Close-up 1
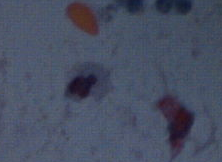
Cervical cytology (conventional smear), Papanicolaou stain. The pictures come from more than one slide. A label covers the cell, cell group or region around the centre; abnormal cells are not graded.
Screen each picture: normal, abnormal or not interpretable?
Interpretation: not interpretable.
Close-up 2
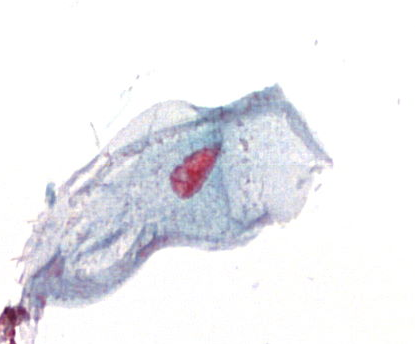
Read as abnormal cells (epithelial cell abnormality).
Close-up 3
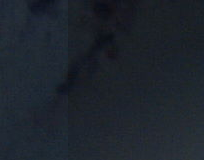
Read as not interpretable.
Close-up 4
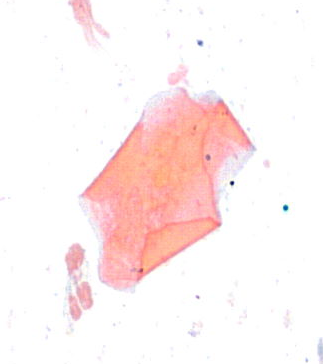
Classified as not interpretable.
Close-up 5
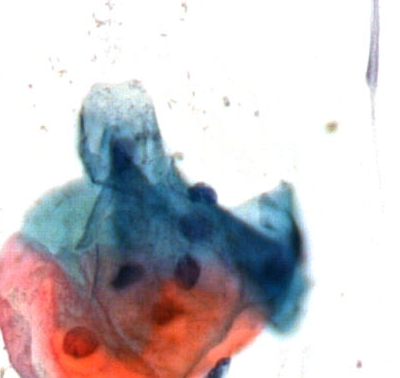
Read as normal cells (NILM).